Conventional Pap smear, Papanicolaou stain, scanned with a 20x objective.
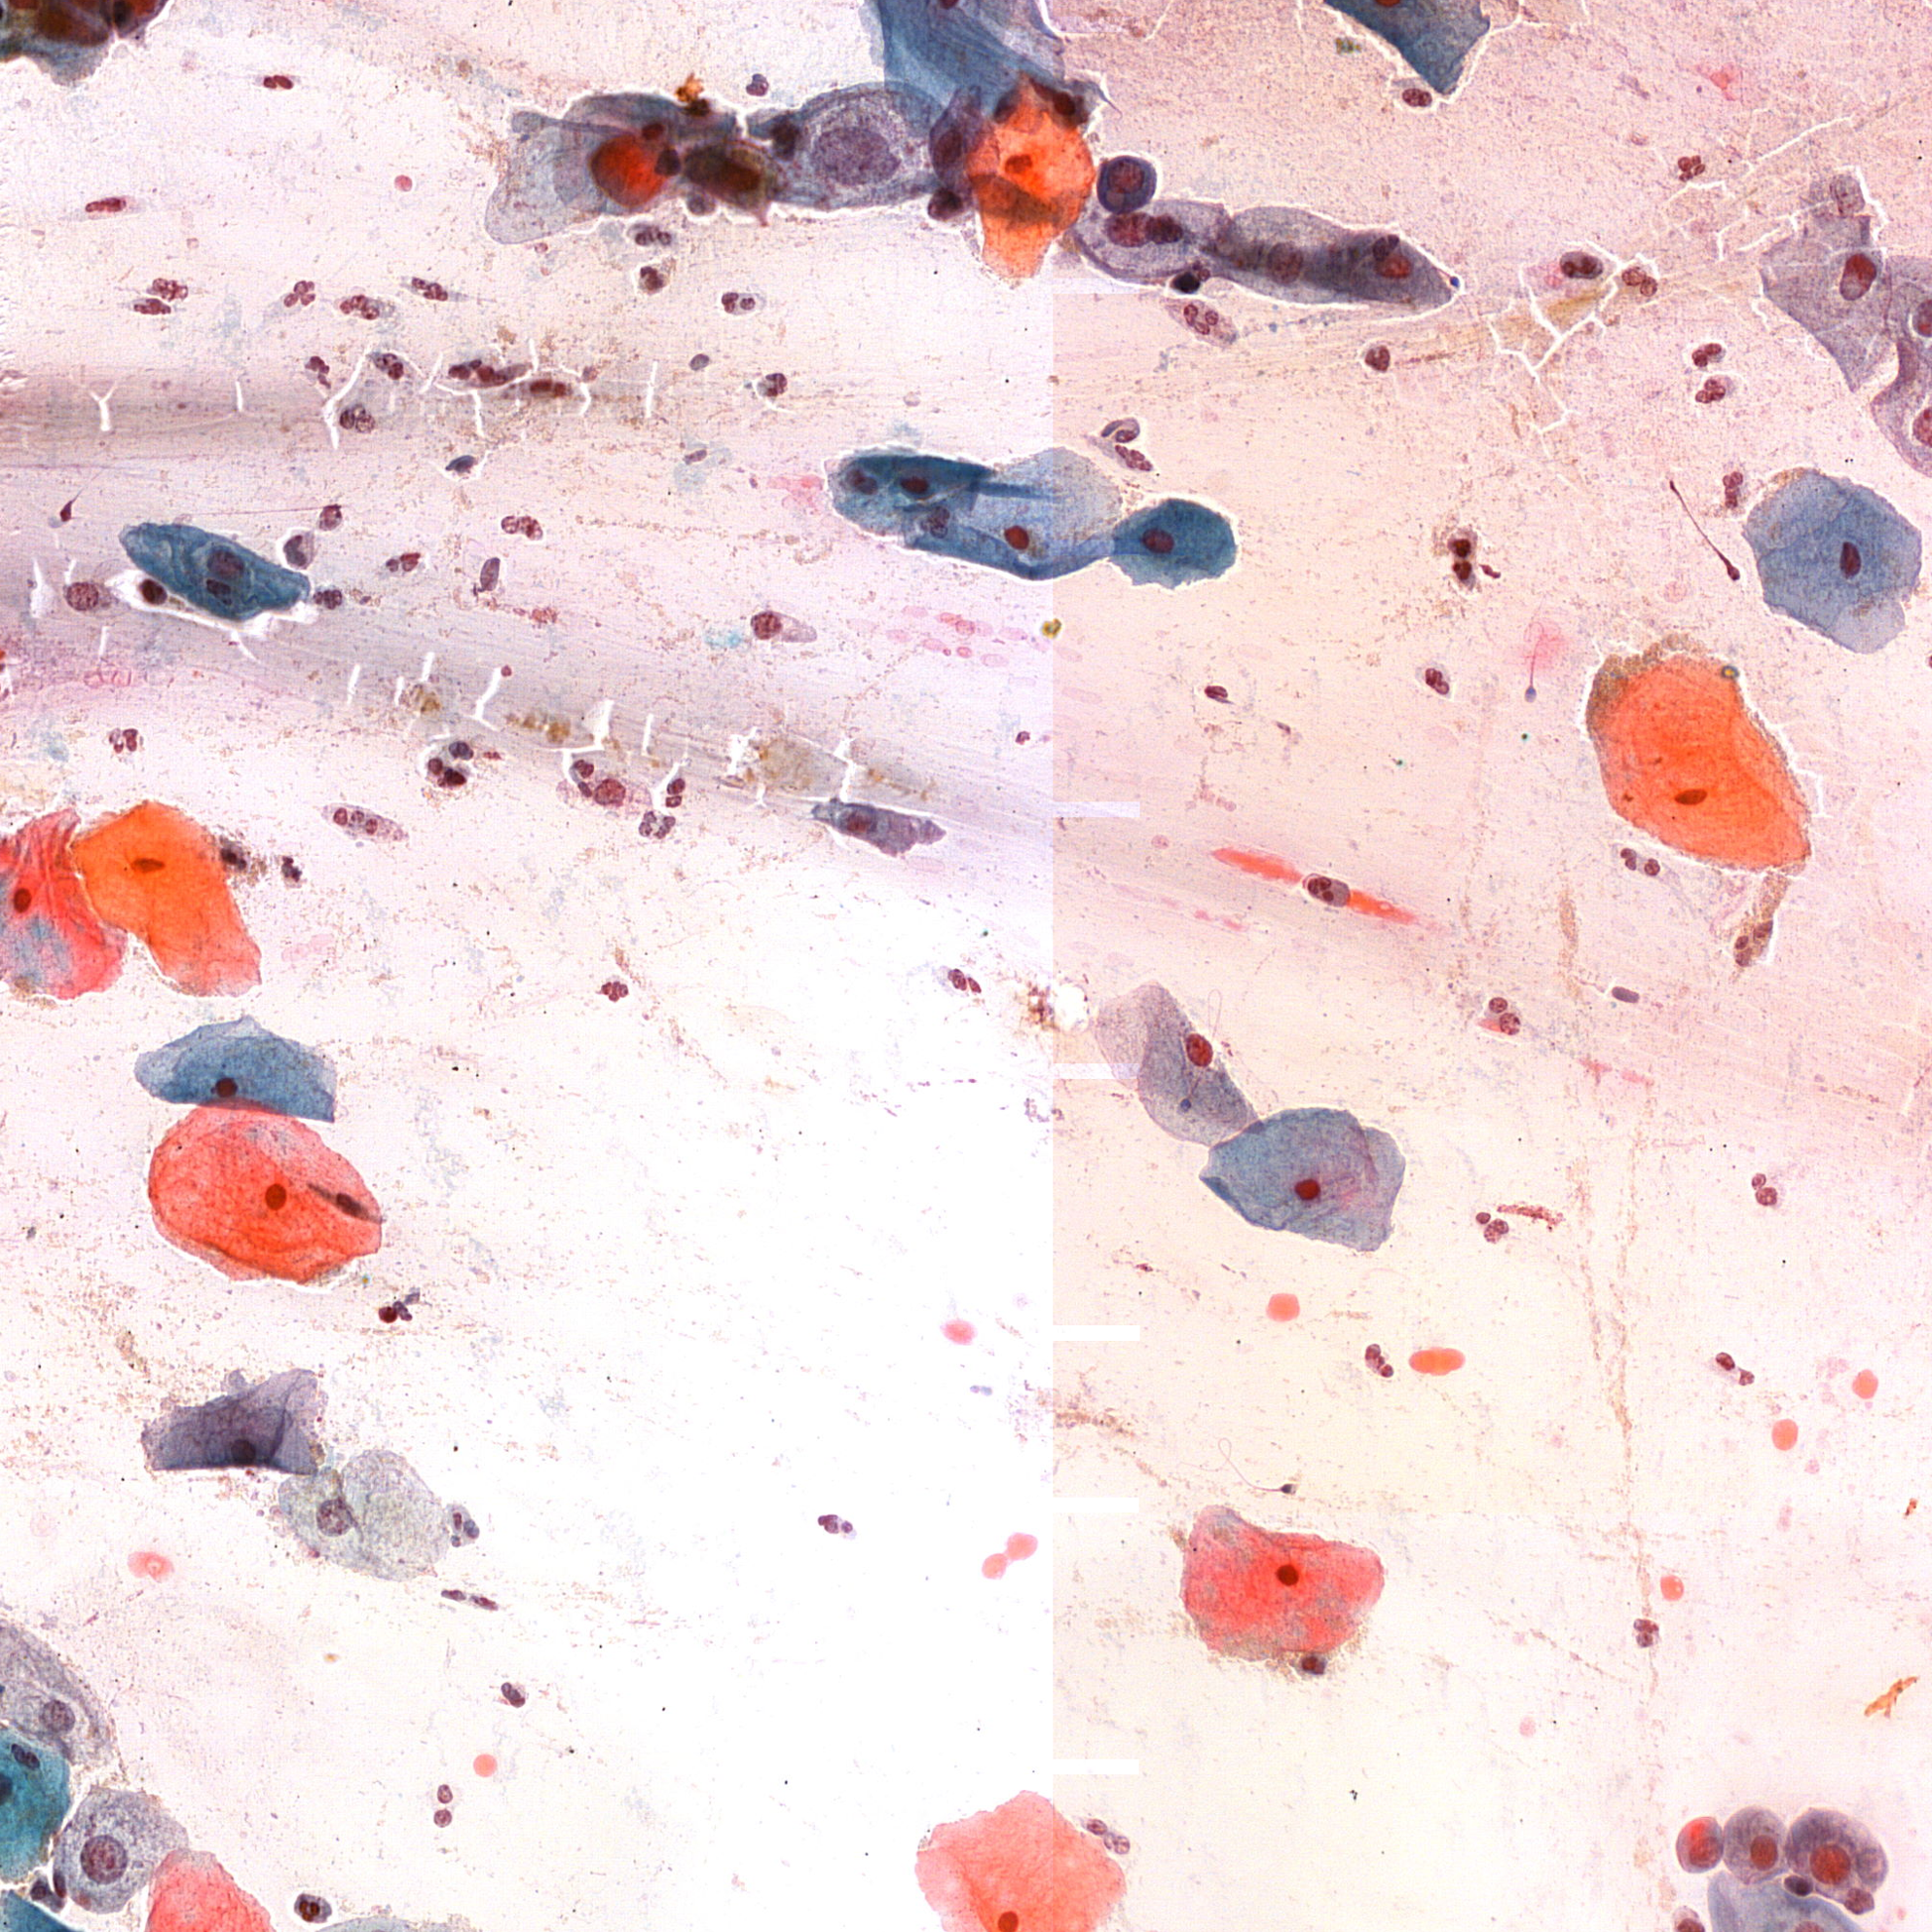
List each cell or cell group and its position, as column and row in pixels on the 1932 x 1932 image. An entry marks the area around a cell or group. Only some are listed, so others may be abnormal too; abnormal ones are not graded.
Epithelial cell abnormality at column 936, row 42
Epithelial cell abnormality at column 1022, row 175
Normal cells (NILM) at column 966, row 511
Normal cells (NILM) at column 1701, row 753
Normal cells (NILM) at column 176, row 898
Normal cells (NILM) at column 261, row 1188
Normal cells (NILM) at column 1282, row 1605
Epithelial cell abnormality at column 30, row 1804
Normal cells (NILM) at column 1002, row 1872